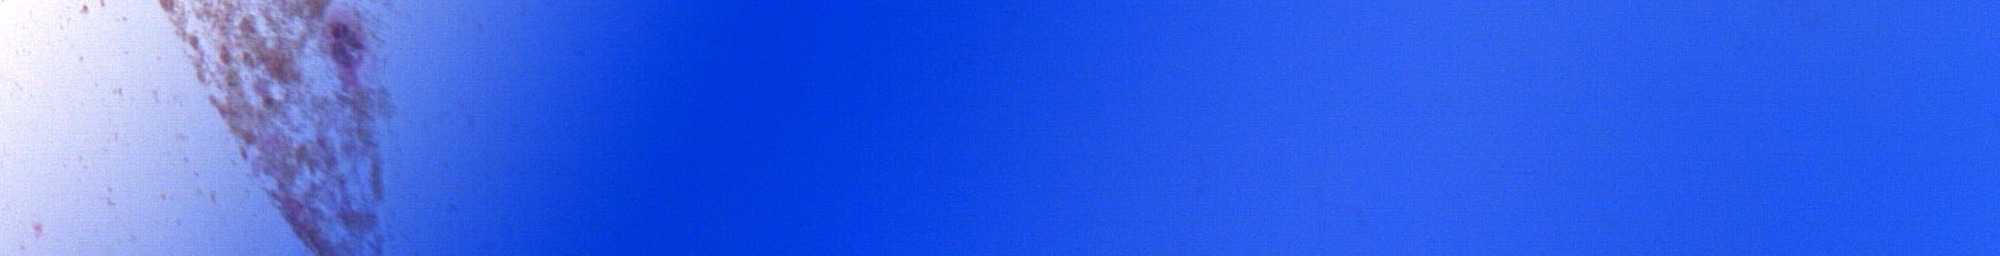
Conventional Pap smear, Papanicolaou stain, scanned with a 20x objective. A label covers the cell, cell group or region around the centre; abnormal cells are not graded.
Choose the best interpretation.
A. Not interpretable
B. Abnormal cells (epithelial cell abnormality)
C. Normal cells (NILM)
A. Not interpretable